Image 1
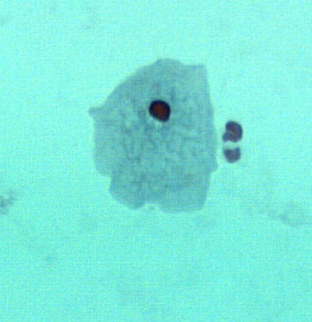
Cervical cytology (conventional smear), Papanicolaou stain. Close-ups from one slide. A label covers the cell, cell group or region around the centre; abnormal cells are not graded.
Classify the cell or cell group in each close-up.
Interpretation: negative for intraepithelial lesion or malignancy (NILM).
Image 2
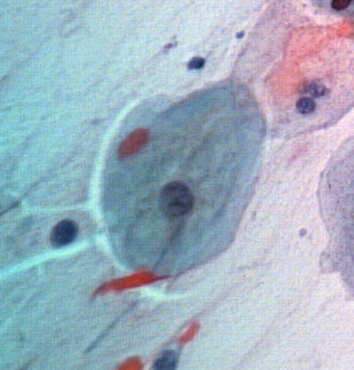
Seen here: negative for intraepithelial lesion or malignancy (NILM).
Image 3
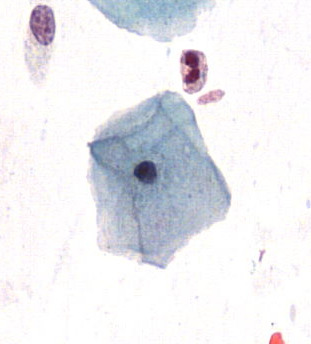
Seen here: negative for intraepithelial lesion or malignancy (NILM).